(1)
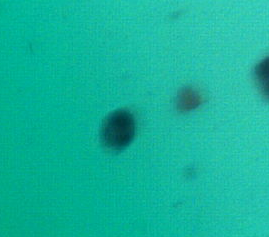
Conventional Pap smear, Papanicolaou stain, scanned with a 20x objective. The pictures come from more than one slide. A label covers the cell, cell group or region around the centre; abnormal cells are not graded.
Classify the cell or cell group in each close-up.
Read as not interpretable.
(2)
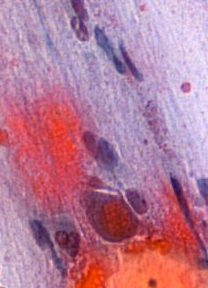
Read as not interpretable.
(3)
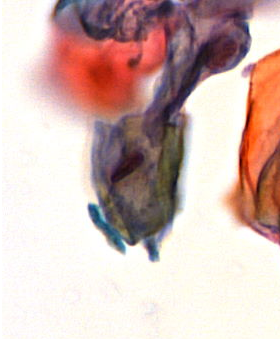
Read as not interpretable.
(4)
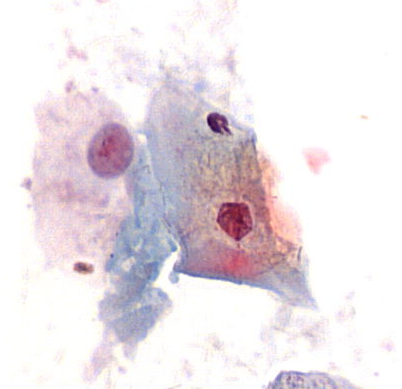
Read as normal cells (NILM).
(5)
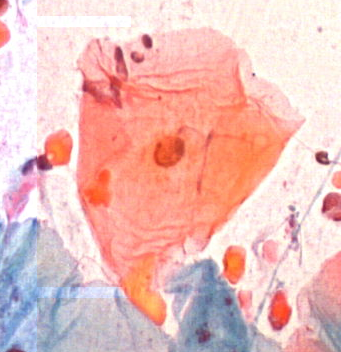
Seen here: normal cells (NILM).
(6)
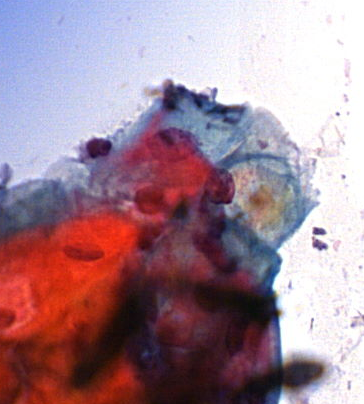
Classified as normal cells (NILM).
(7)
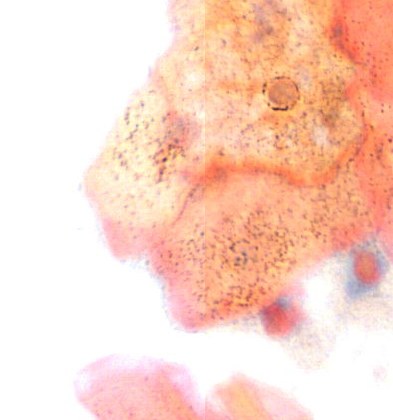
Classified as not interpretable.
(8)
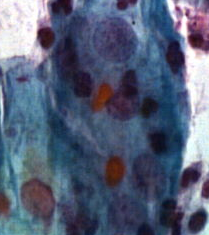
Read as abnormal epithelial cells.